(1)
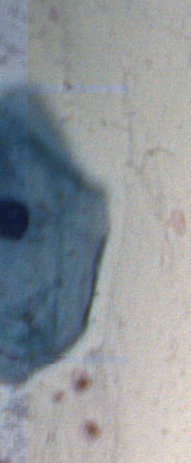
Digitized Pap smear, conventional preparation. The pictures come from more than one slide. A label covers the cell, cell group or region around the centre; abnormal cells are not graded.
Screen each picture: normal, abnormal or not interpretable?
Seen here: not interpretable.
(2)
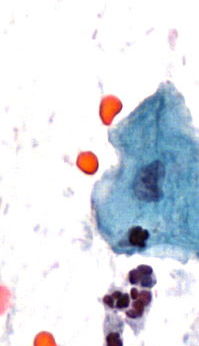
Interpretation: abnormal cells (epithelial cell abnormality).
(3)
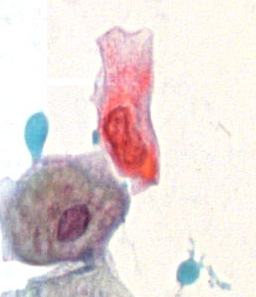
Classified as normal cells (NILM).
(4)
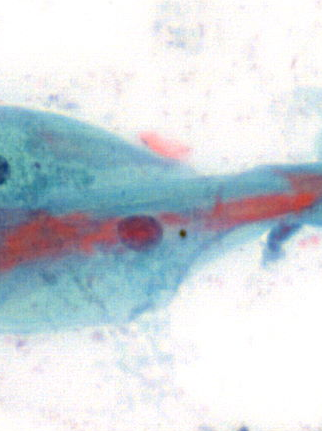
Seen here: normal cells (NILM).